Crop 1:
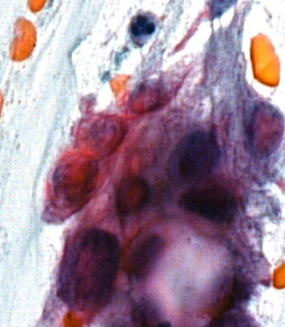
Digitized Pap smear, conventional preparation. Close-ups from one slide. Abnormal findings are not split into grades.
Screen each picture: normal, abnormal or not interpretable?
Abnormal cells (epithelial cell abnormality).
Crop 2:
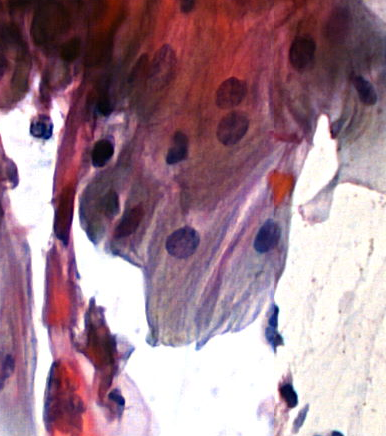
Interpretation: normal, NILM.
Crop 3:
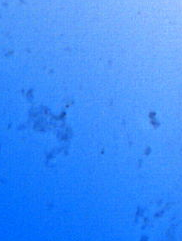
Unsuitable for assessment.
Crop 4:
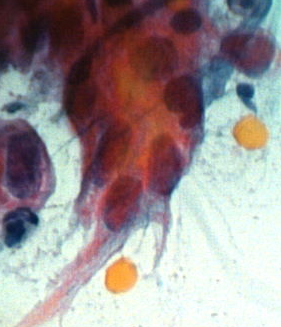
Interpretation: abnormal cells (epithelial cell abnormality).
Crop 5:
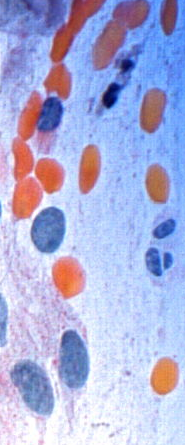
Interpretation: unsuitable for assessment.
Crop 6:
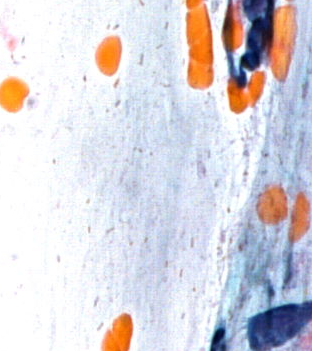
Interpretation: unsuitable for assessment.